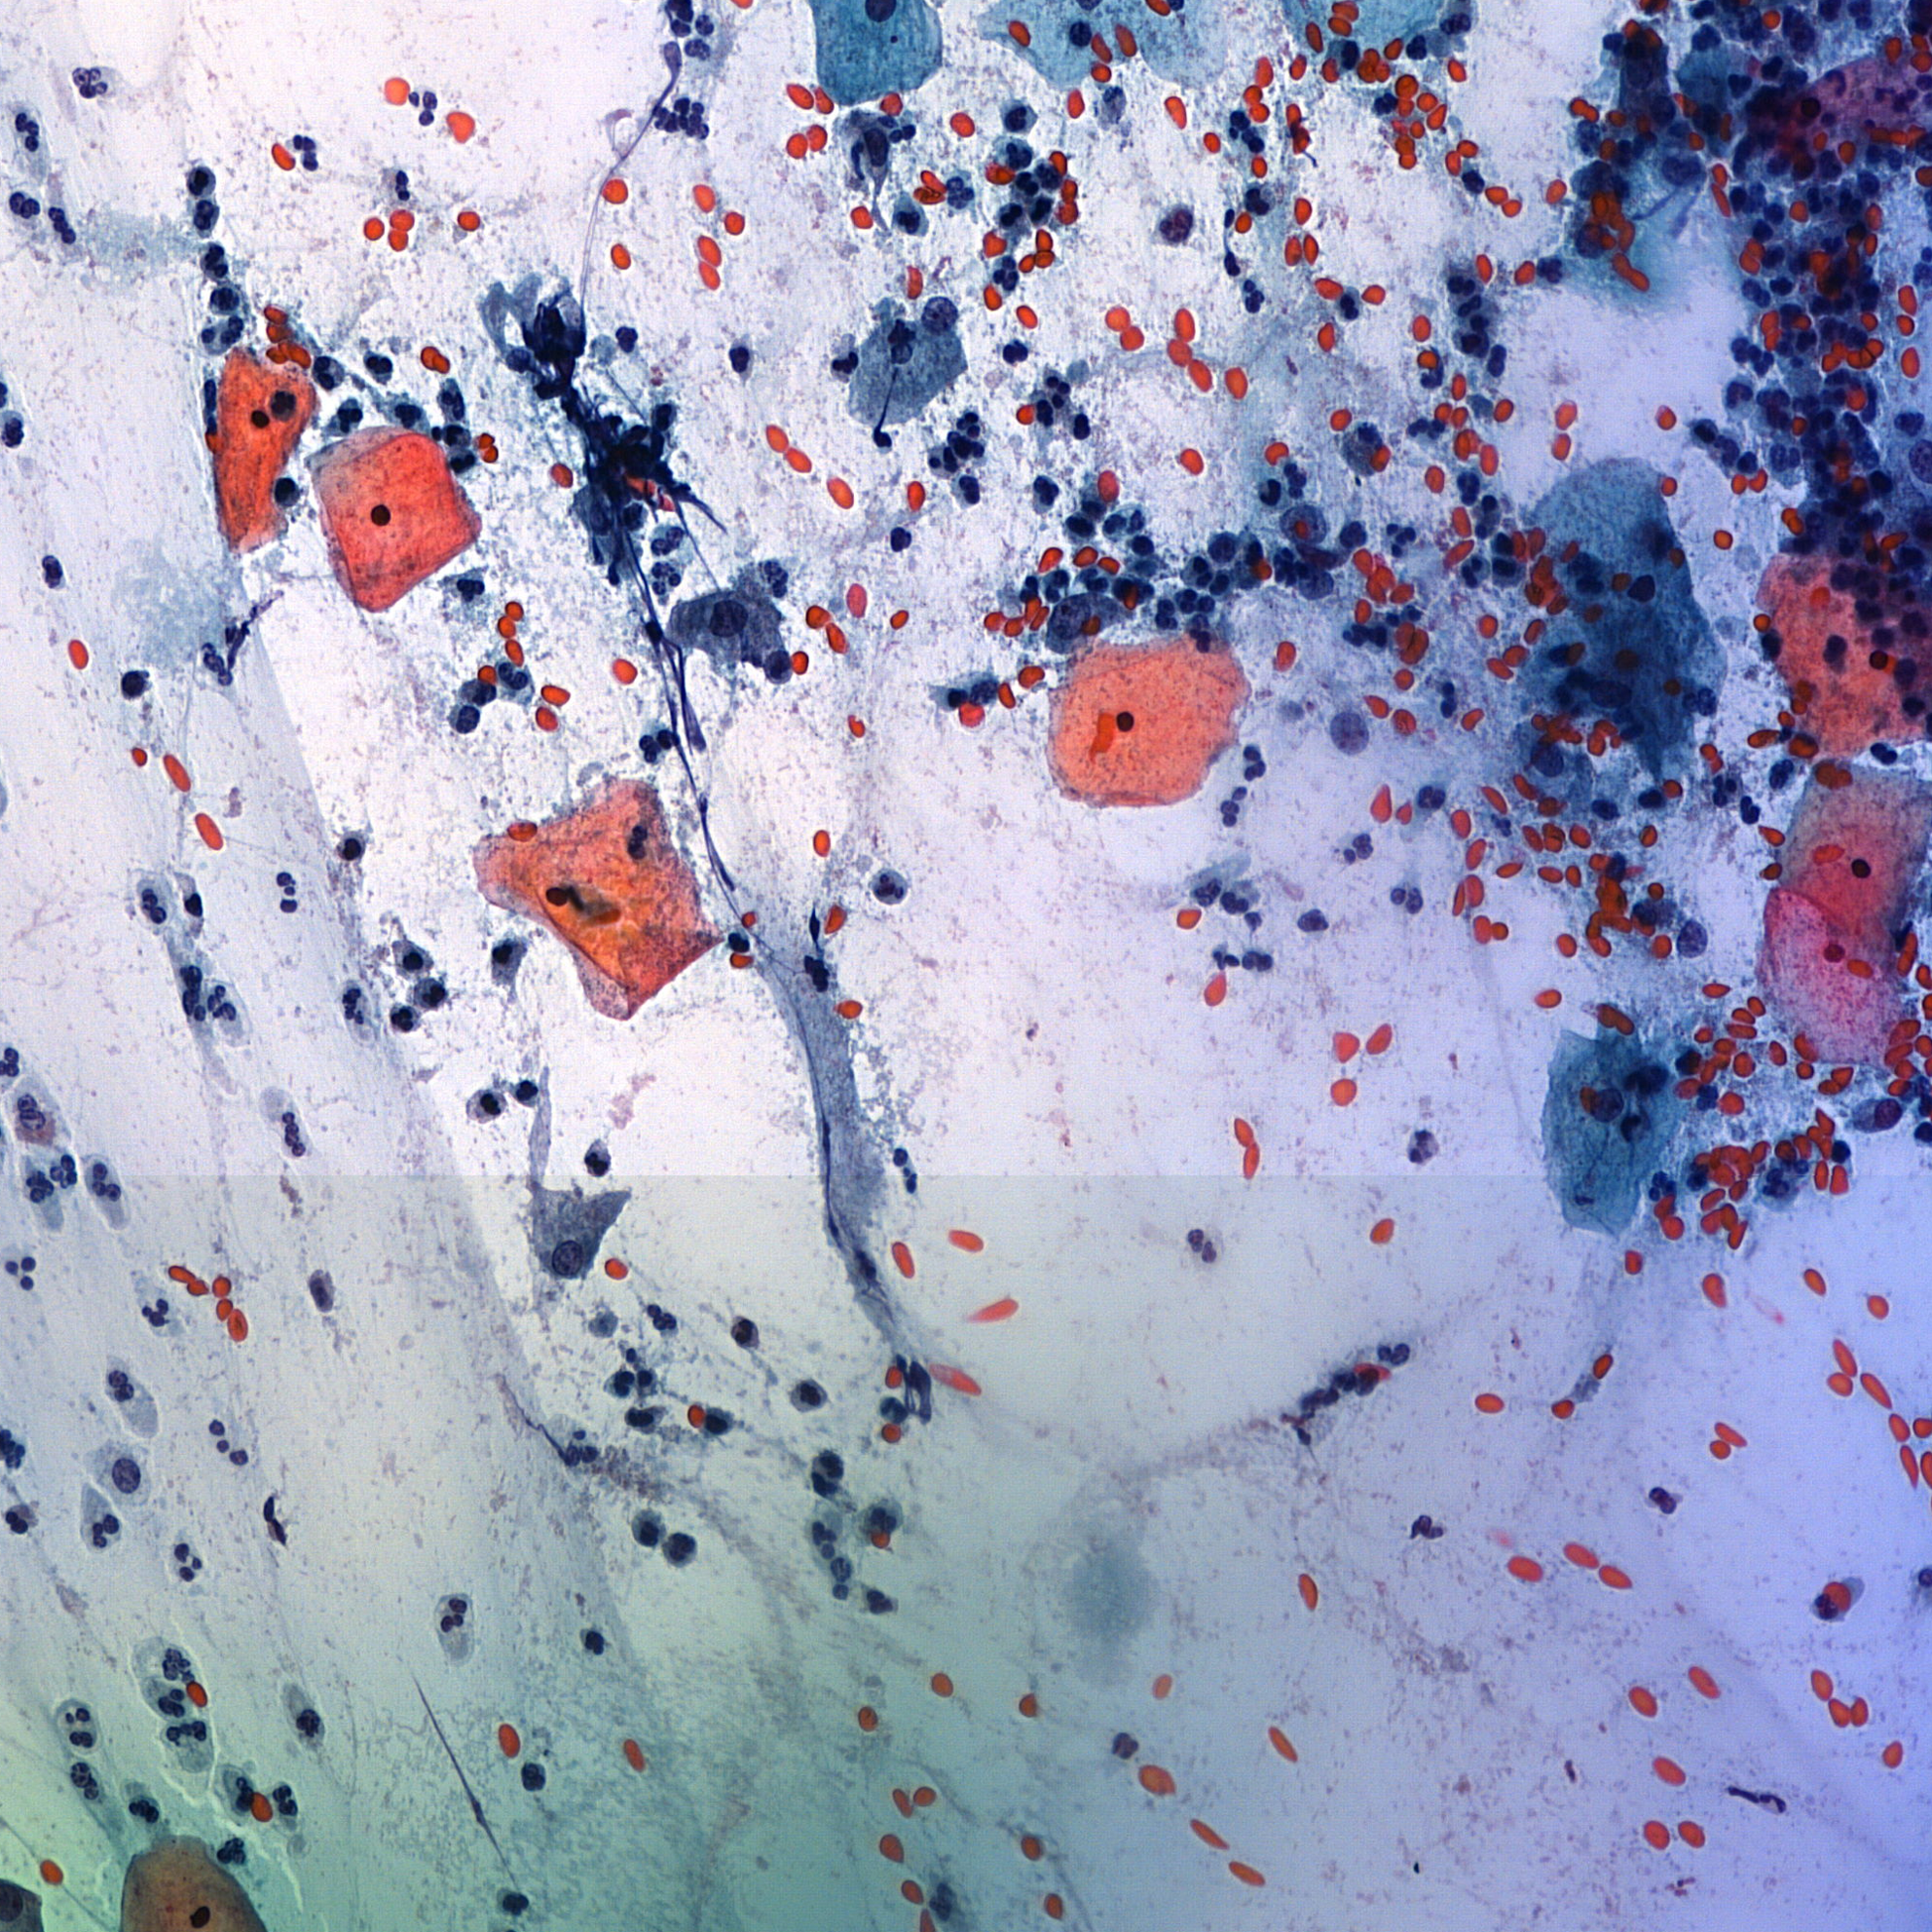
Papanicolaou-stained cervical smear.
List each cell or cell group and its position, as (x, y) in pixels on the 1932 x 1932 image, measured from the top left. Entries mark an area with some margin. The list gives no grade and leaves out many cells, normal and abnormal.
Normal, NILM: (906, 358); (254, 444); (1602, 494); (396, 510); (1810, 631); (1149, 724); (1857, 887); (595, 893); (1894, 900)
Not suitable for evaluation: (1511, 118); (1576, 339); (1389, 706); (1114, 1611)